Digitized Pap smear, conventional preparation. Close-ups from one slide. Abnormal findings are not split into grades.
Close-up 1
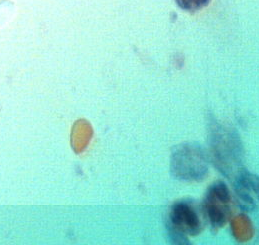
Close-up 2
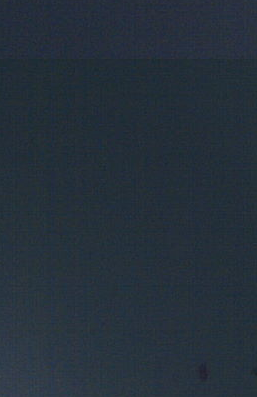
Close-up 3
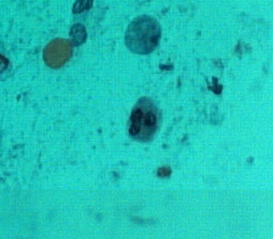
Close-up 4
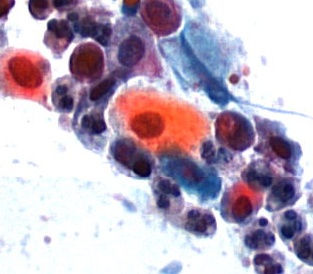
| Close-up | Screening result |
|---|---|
| 1 | unsuitable for assessment |
| 2 | unsuitable for assessment |
| 3 | unsuitable for assessment |
| 4 | abnormal epithelial cells |